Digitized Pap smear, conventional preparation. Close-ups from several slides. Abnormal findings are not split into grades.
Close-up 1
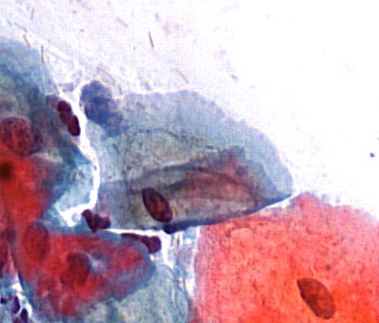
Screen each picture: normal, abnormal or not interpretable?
Read as normal, NILM.
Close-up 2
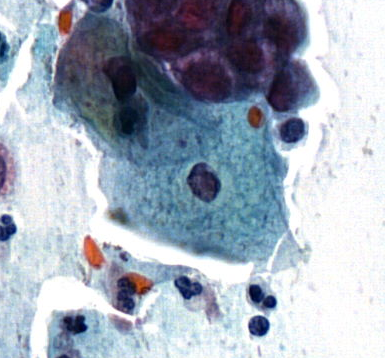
Seen here: normal, NILM.
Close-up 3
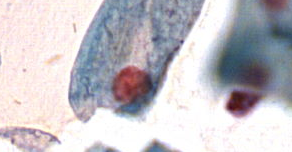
Seen here: normal, NILM.
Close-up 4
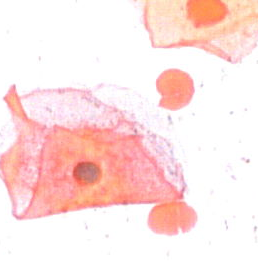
Seen here: normal, NILM.